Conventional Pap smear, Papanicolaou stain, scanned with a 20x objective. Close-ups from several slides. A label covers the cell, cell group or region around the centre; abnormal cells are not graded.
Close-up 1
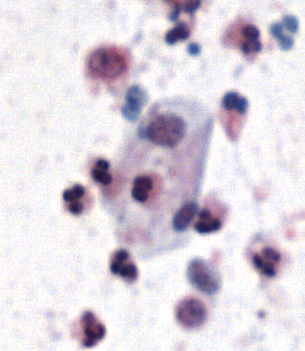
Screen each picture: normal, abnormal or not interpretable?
Not suitable for evaluation.
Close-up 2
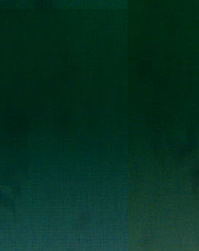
Seen here: not suitable for evaluation.
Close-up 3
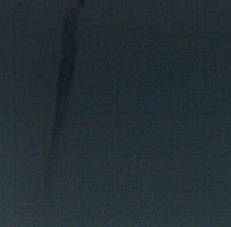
Classified as not suitable for evaluation.
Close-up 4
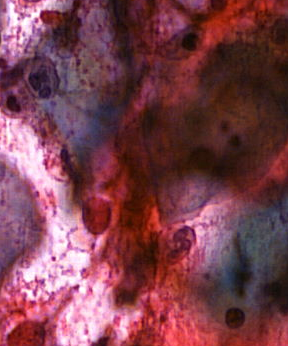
Read as not suitable for evaluation.
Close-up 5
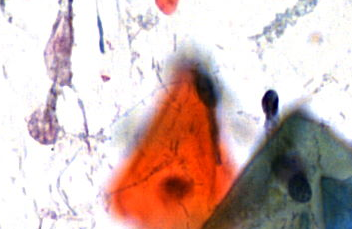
Not suitable for evaluation.
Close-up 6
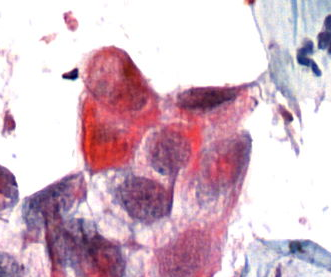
Read as epithelial cell abnormality.